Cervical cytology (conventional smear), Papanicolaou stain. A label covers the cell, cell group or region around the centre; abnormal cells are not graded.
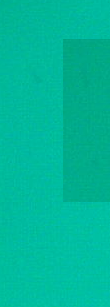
{"screening_result": "not interpretable"}